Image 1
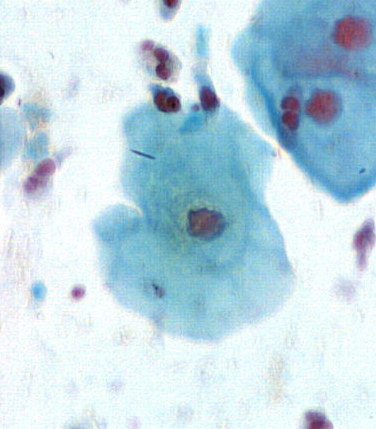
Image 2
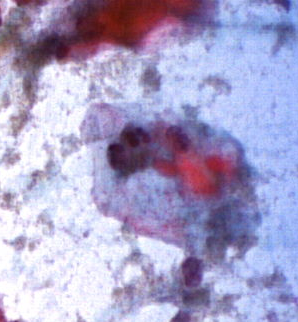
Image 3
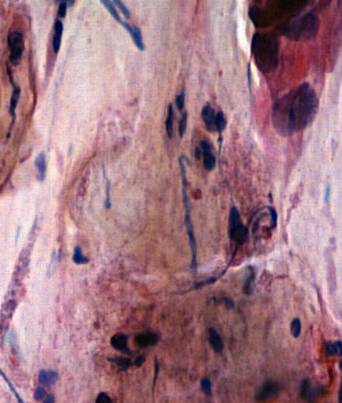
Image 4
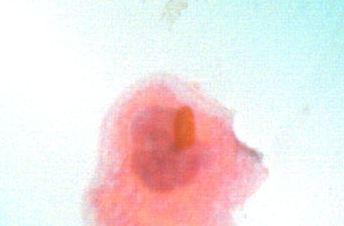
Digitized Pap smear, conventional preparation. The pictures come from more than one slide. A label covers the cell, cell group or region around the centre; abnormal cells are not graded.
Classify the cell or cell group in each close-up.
Image 1: normal, NILM
Image 2: not suitable for evaluation
Image 3: abnormal cells (epithelial cell abnormality)
Image 4: abnormal cells (epithelial cell abnormality)